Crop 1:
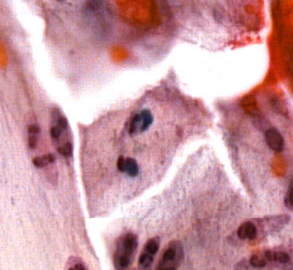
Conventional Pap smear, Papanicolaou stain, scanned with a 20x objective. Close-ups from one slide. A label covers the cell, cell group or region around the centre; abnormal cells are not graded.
Seen here: not interpretable.
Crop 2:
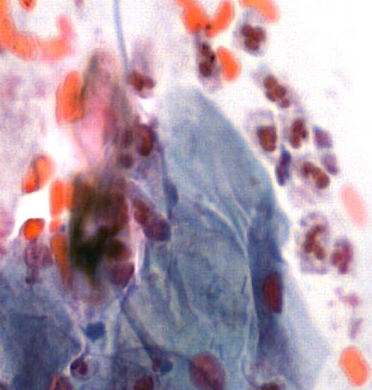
Interpretation: normal, NILM.
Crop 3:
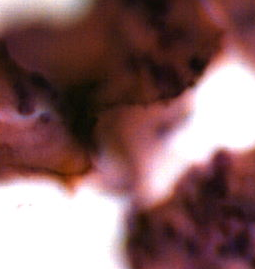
Not interpretable.